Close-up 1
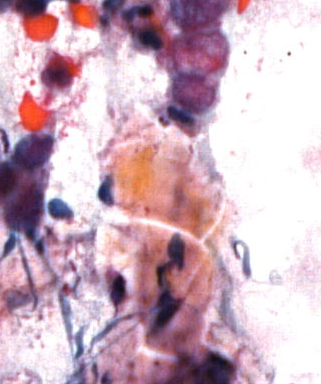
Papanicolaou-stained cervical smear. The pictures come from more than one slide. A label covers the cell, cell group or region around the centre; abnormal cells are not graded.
Read as abnormal epithelial cells.
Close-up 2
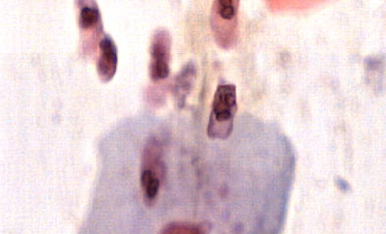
Seen here: normal, NILM.
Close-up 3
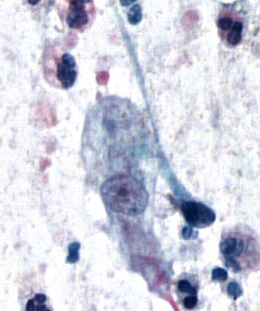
Interpretation: unsuitable for assessment.
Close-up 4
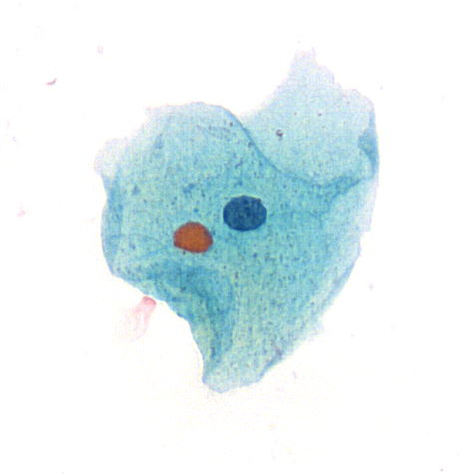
Seen here: normal, NILM.